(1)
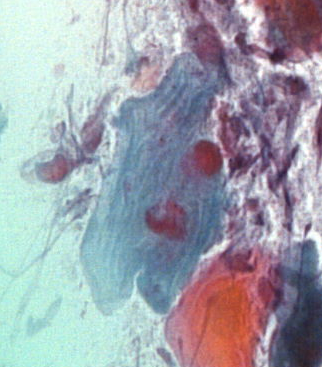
Cervical cytology (conventional smear), Papanicolaou stain.
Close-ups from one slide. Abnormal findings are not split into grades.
Classified as abnormal cells (epithelial cell abnormality).
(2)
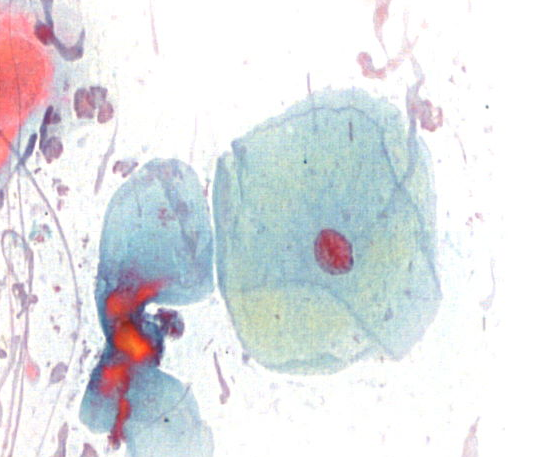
Interpretation: normal cells (NILM).
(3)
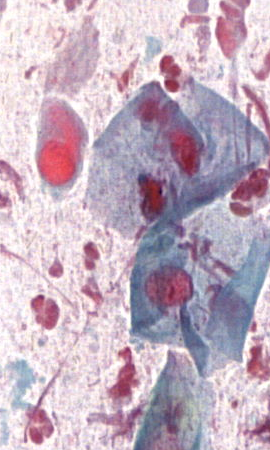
Interpretation: normal cells (NILM).